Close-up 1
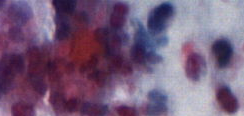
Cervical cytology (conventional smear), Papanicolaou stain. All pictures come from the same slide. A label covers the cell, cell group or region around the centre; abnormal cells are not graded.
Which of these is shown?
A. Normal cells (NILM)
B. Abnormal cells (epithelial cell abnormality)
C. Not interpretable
C. Not interpretable
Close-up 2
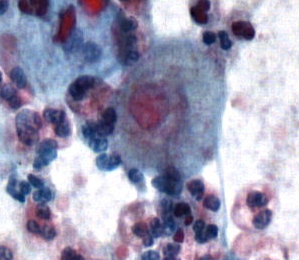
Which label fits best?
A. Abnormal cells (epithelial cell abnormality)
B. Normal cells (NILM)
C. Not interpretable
C. Not interpretable